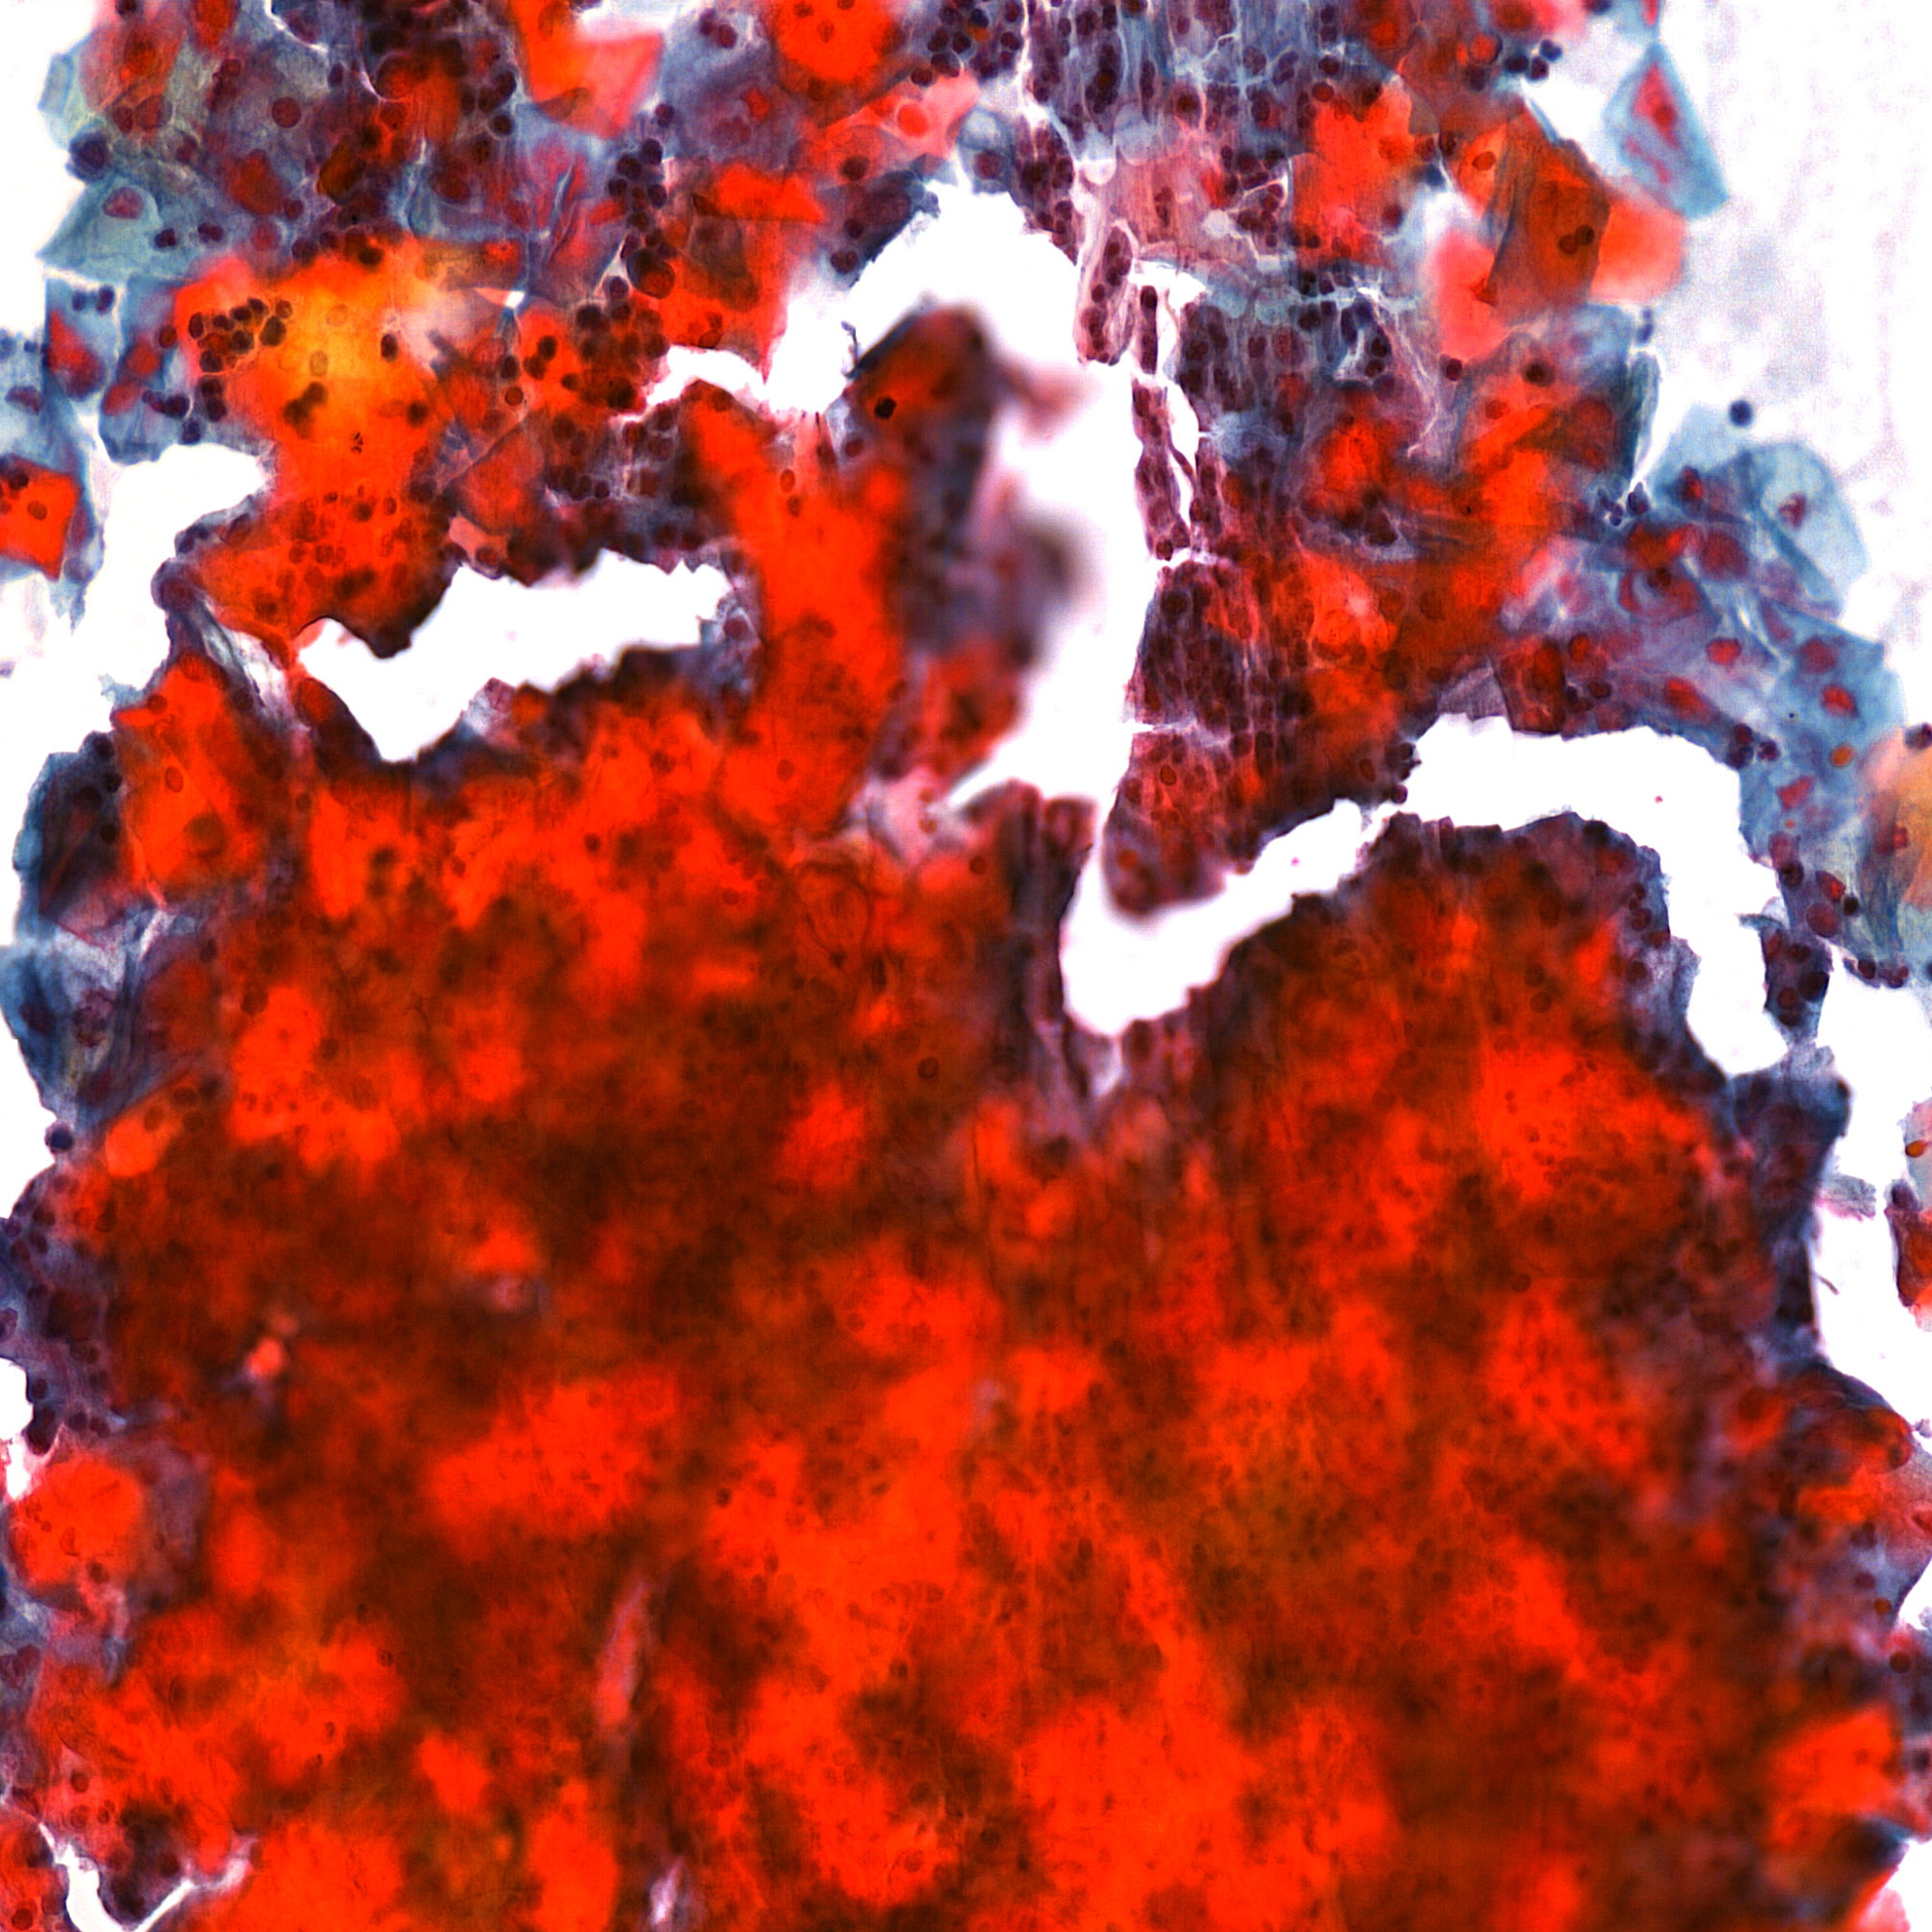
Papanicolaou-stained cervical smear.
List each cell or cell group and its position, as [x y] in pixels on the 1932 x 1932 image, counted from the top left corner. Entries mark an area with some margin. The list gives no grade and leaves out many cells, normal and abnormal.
- [577 62]: normal cells (NILM)
- [861 94]: normal cells (NILM)
- [12 361]: normal cells (NILM)
- [1755 497]: normal cells (NILM)
- [43 519]: normal cells (NILM)
- [1886 947]: normal cells (NILM)
- [35 990]: normal cells (NILM)